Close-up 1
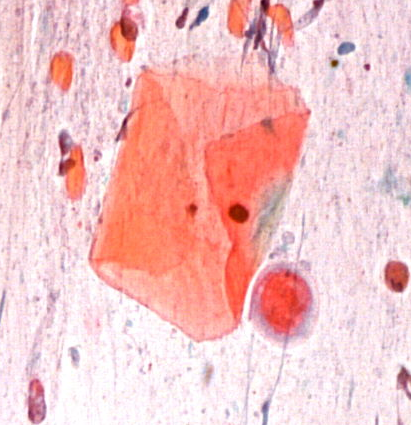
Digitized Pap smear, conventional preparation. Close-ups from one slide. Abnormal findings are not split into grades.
Screening result: normal, NILM
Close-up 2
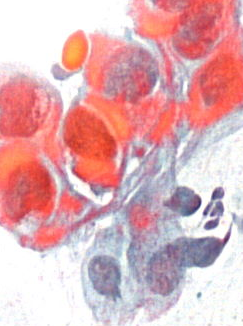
Screening result: abnormal epithelial cells
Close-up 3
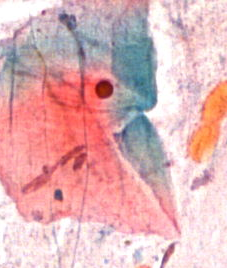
Screening result: normal, NILM
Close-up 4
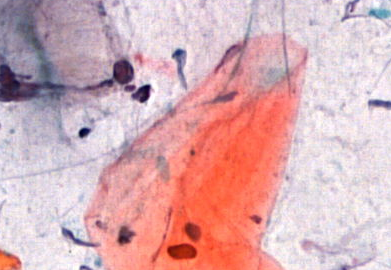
Screening result: normal, NILM
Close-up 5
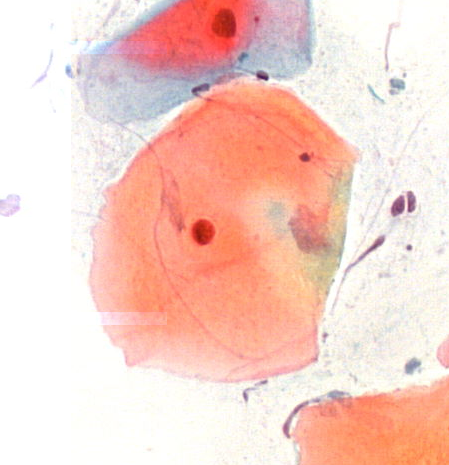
Screening result: normal, NILM
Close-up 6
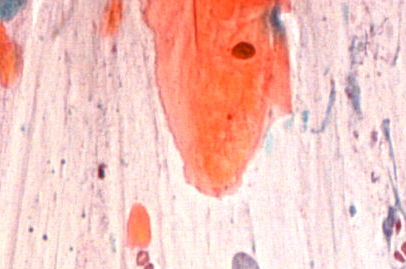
Screening result: normal, NILM
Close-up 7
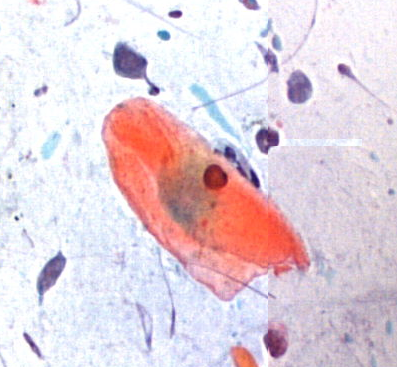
Screening result: normal, NILM
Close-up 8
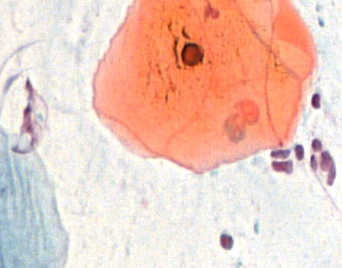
Screening result: normal, NILM